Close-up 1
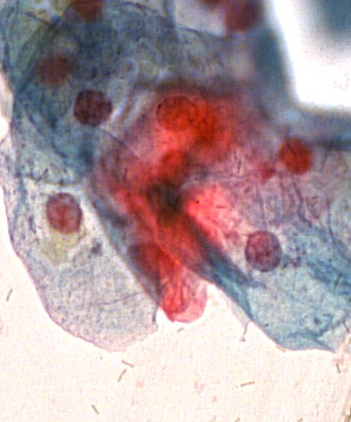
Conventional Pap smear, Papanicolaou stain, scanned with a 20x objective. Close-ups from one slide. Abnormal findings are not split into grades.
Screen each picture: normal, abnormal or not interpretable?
Interpretation: normal, NILM.
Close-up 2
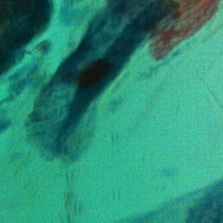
Seen here: not suitable for evaluation.
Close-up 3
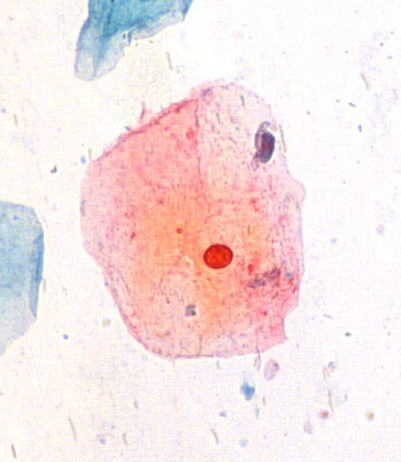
Normal, NILM.
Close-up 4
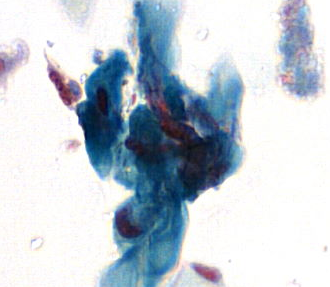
Not suitable for evaluation.